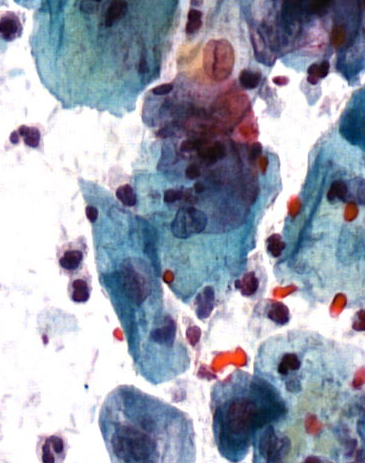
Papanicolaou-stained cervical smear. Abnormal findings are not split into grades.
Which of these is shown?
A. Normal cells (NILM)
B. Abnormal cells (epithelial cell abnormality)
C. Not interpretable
B. Abnormal cells (epithelial cell abnormality)